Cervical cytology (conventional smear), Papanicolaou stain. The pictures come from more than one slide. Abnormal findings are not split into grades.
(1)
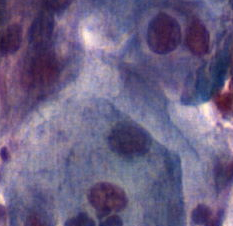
{"screening_result": "normal cells (NILM)"}
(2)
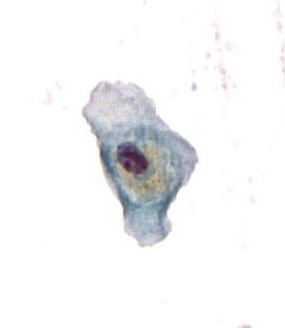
{"screening_result": "normal cells (NILM)"}
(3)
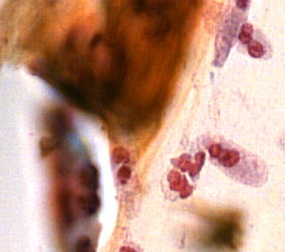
{"screening_result": "abnormal cells (epithelial cell abnormality)"}
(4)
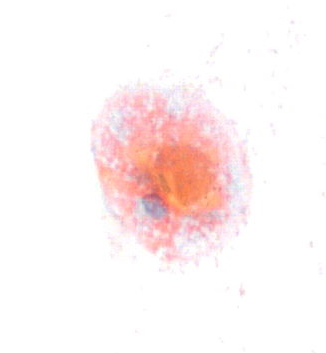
{"screening_result": "not interpretable"}
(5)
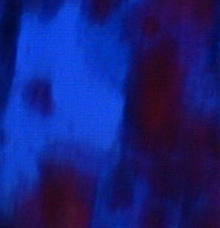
{"screening_result": "not interpretable"}
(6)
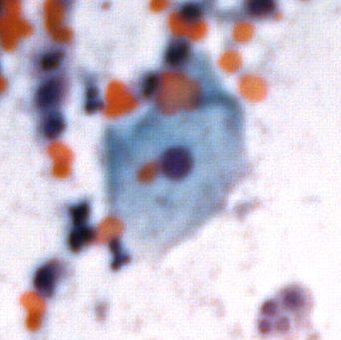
{"screening_result": "not interpretable"}
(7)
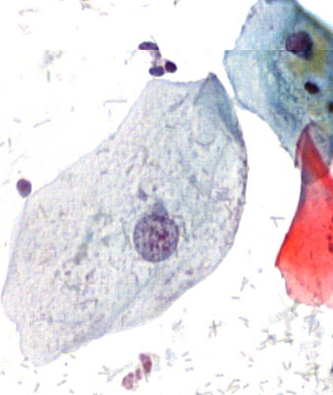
{"screening_result": "normal cells (NILM)"}
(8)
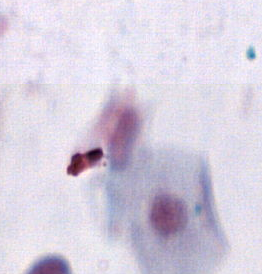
{"screening_result": "not interpretable"}